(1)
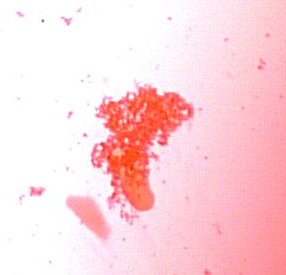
Papanicolaou-stained cervical smear.
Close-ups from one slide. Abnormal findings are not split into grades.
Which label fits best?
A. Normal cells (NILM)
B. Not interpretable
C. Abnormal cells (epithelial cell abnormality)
B. Not interpretable
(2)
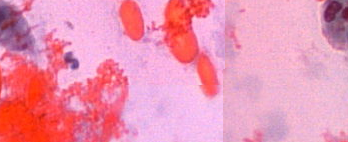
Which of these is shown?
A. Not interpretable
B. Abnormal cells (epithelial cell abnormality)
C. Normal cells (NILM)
A. Not interpretable
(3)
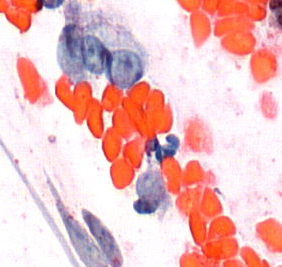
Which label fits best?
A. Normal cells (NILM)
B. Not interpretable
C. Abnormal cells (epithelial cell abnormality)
B. Not interpretable